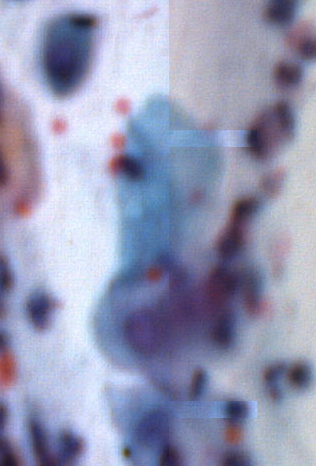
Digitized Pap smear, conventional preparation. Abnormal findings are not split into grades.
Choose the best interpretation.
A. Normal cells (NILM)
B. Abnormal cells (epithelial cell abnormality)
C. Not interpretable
C. Not interpretable